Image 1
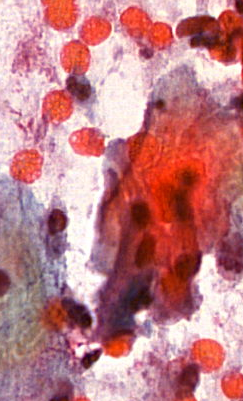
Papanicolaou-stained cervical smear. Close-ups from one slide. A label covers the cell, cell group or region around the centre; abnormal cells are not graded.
Screening result: normal, NILM
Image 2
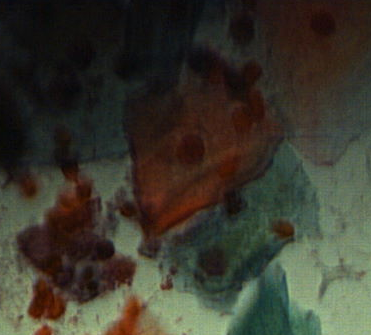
Screening result: normal, NILM
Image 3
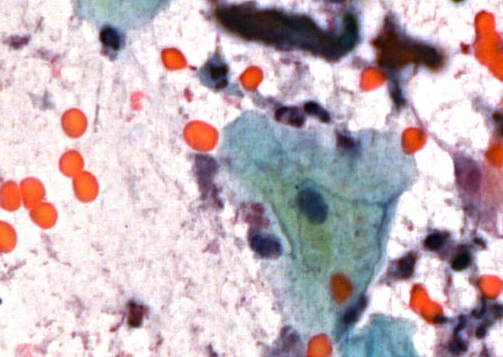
Screening result: normal, NILM